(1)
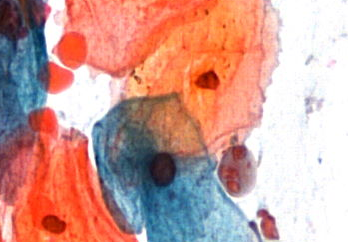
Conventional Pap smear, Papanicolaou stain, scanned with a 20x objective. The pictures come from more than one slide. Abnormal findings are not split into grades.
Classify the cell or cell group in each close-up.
Classified as normal, NILM.
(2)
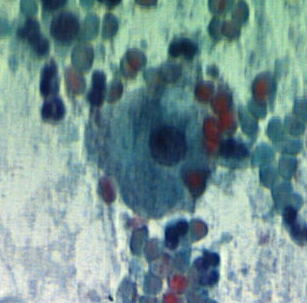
Read as normal, NILM.
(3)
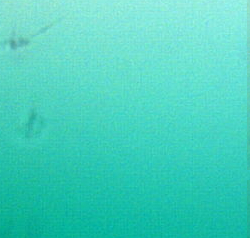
Read as not suitable for evaluation.
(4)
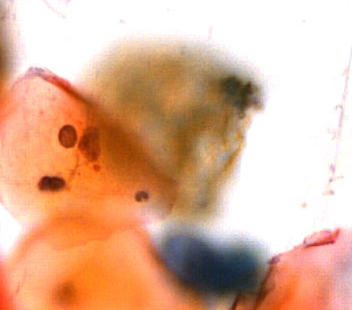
Seen here: normal, NILM.
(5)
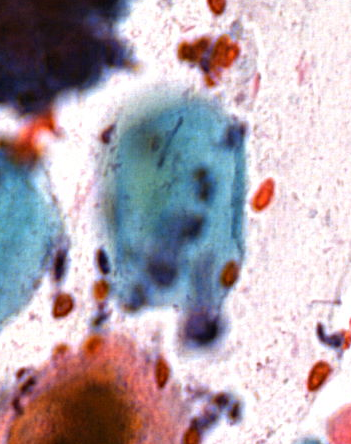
Read as not suitable for evaluation.